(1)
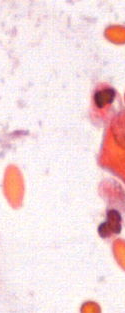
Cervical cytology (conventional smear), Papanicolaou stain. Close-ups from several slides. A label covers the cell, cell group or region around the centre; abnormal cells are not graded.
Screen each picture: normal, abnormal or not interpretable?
Classified as not suitable for evaluation.
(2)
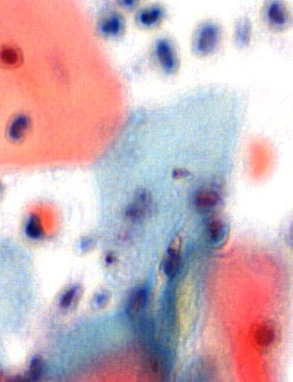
Read as not suitable for evaluation.